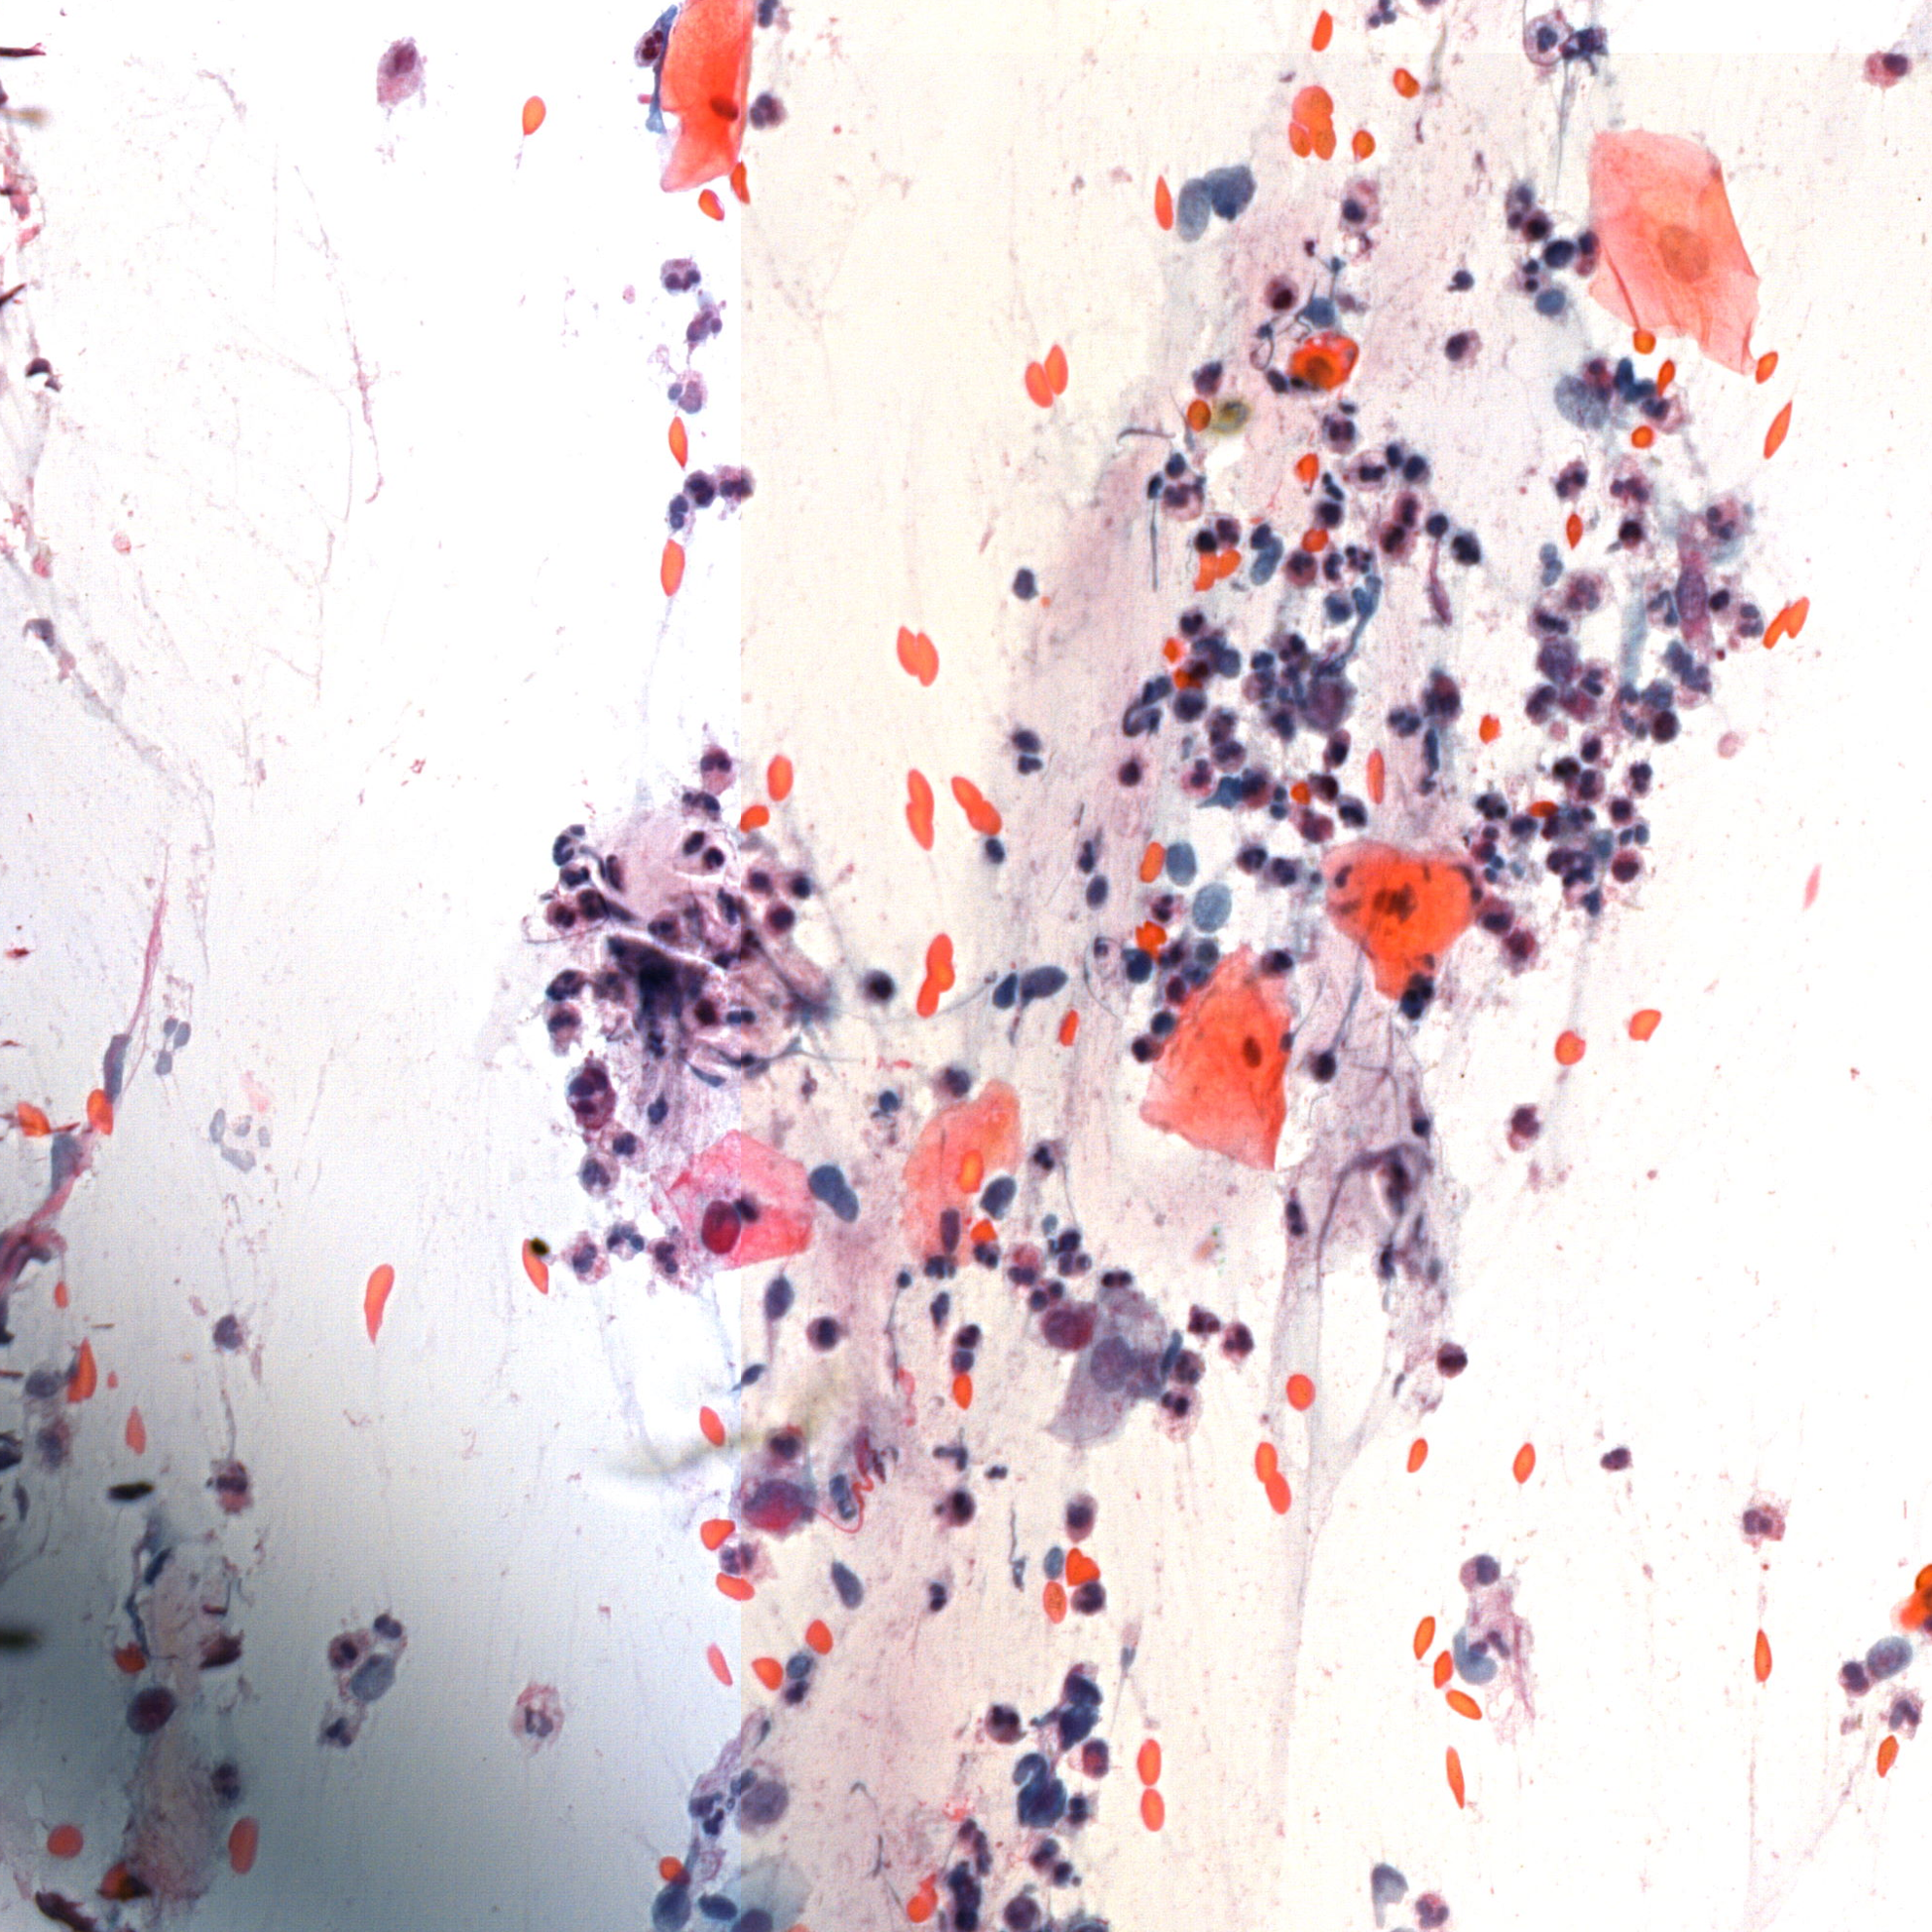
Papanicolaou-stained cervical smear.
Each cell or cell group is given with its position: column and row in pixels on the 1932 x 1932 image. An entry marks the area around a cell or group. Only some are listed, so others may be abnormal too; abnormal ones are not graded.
Normal, NILM at column 707, row 124
Not interpretable at column 1320, row 242
Abnormal cells (epithelial cell abnormality) at column 1672, row 242
Normal, NILM at column 1395, row 925
Normal, NILM at column 1230, row 1054